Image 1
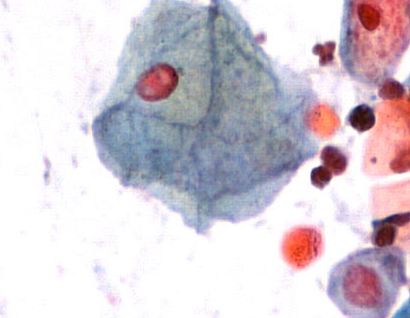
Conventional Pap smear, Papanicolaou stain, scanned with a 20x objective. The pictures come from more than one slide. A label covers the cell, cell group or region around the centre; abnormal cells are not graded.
Seen here: normal cells (NILM).
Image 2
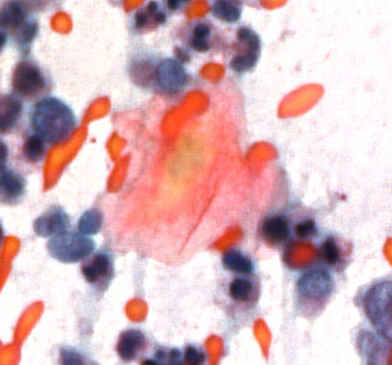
Seen here: abnormal cells (epithelial cell abnormality).